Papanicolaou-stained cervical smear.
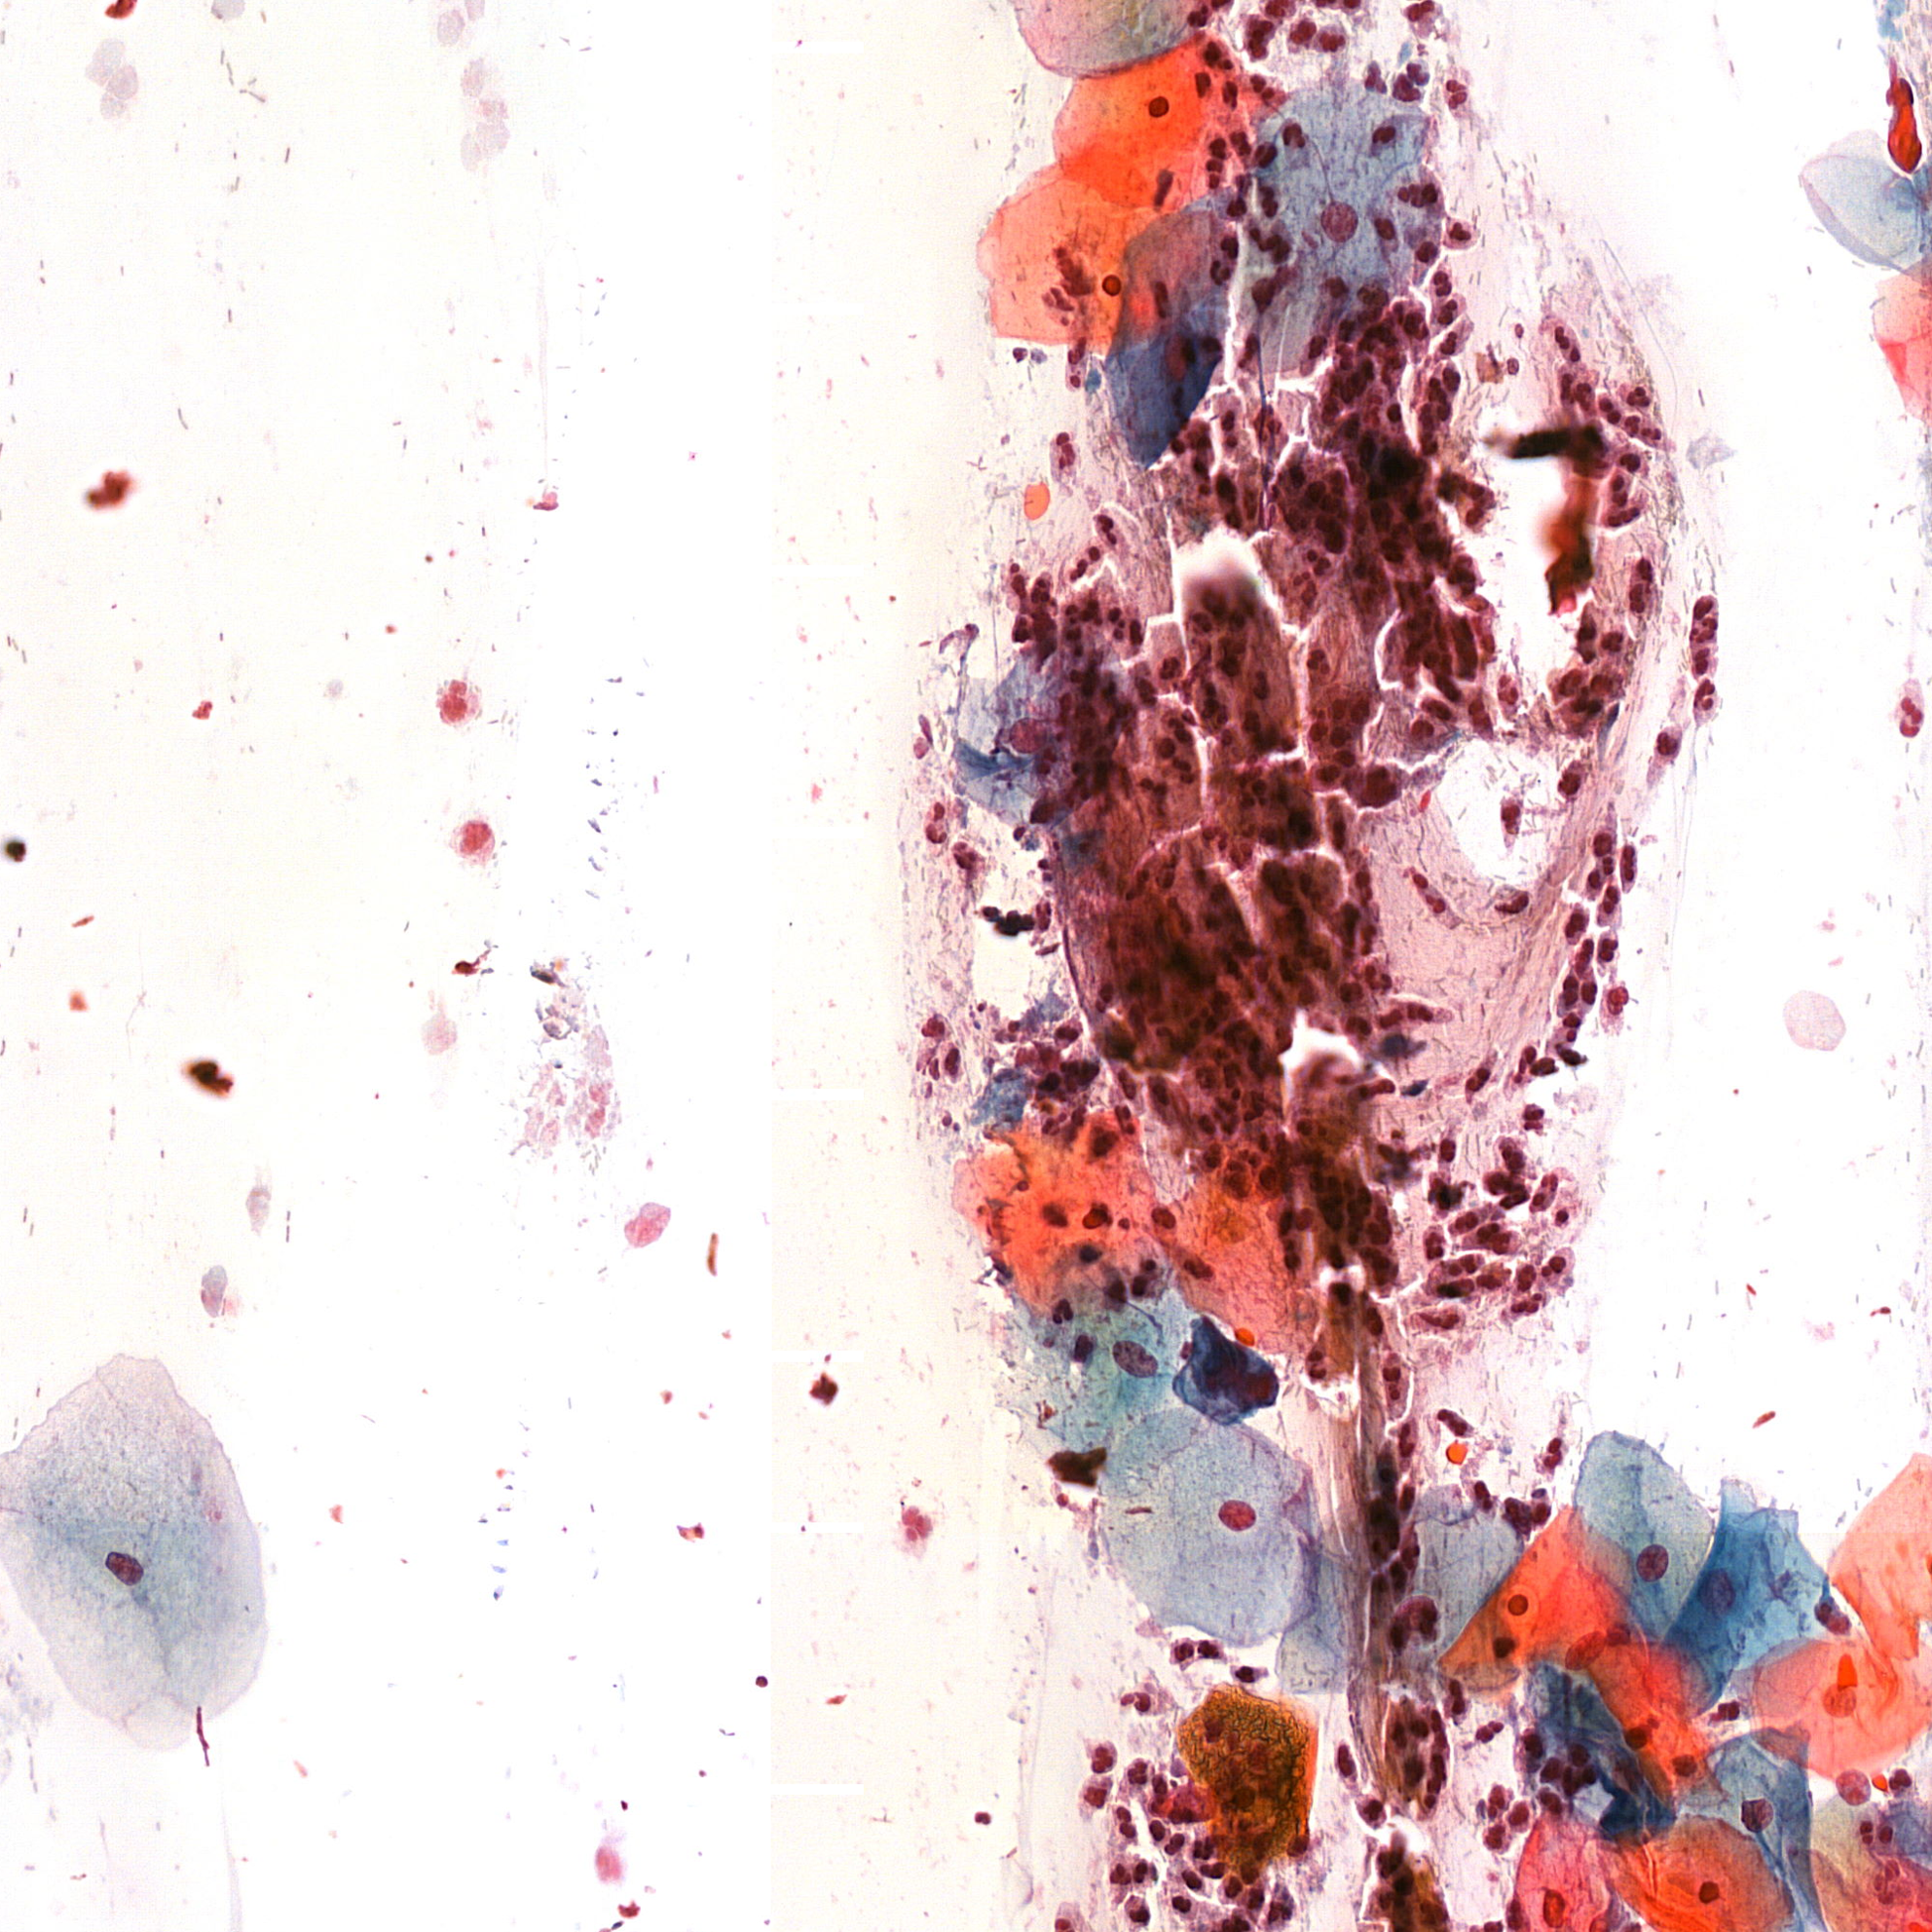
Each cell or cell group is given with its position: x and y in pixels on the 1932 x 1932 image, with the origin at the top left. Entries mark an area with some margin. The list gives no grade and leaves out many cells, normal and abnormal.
- x=1115, y=35: normal cells (NILM)
- x=1350, y=210: normal cells (NILM)
- x=1178, y=282: normal cells (NILM)
- x=173, y=1540: normal cells (NILM)
- x=1701, y=1566: normal cells (NILM)
- x=1437, y=1588: normal cells (NILM)